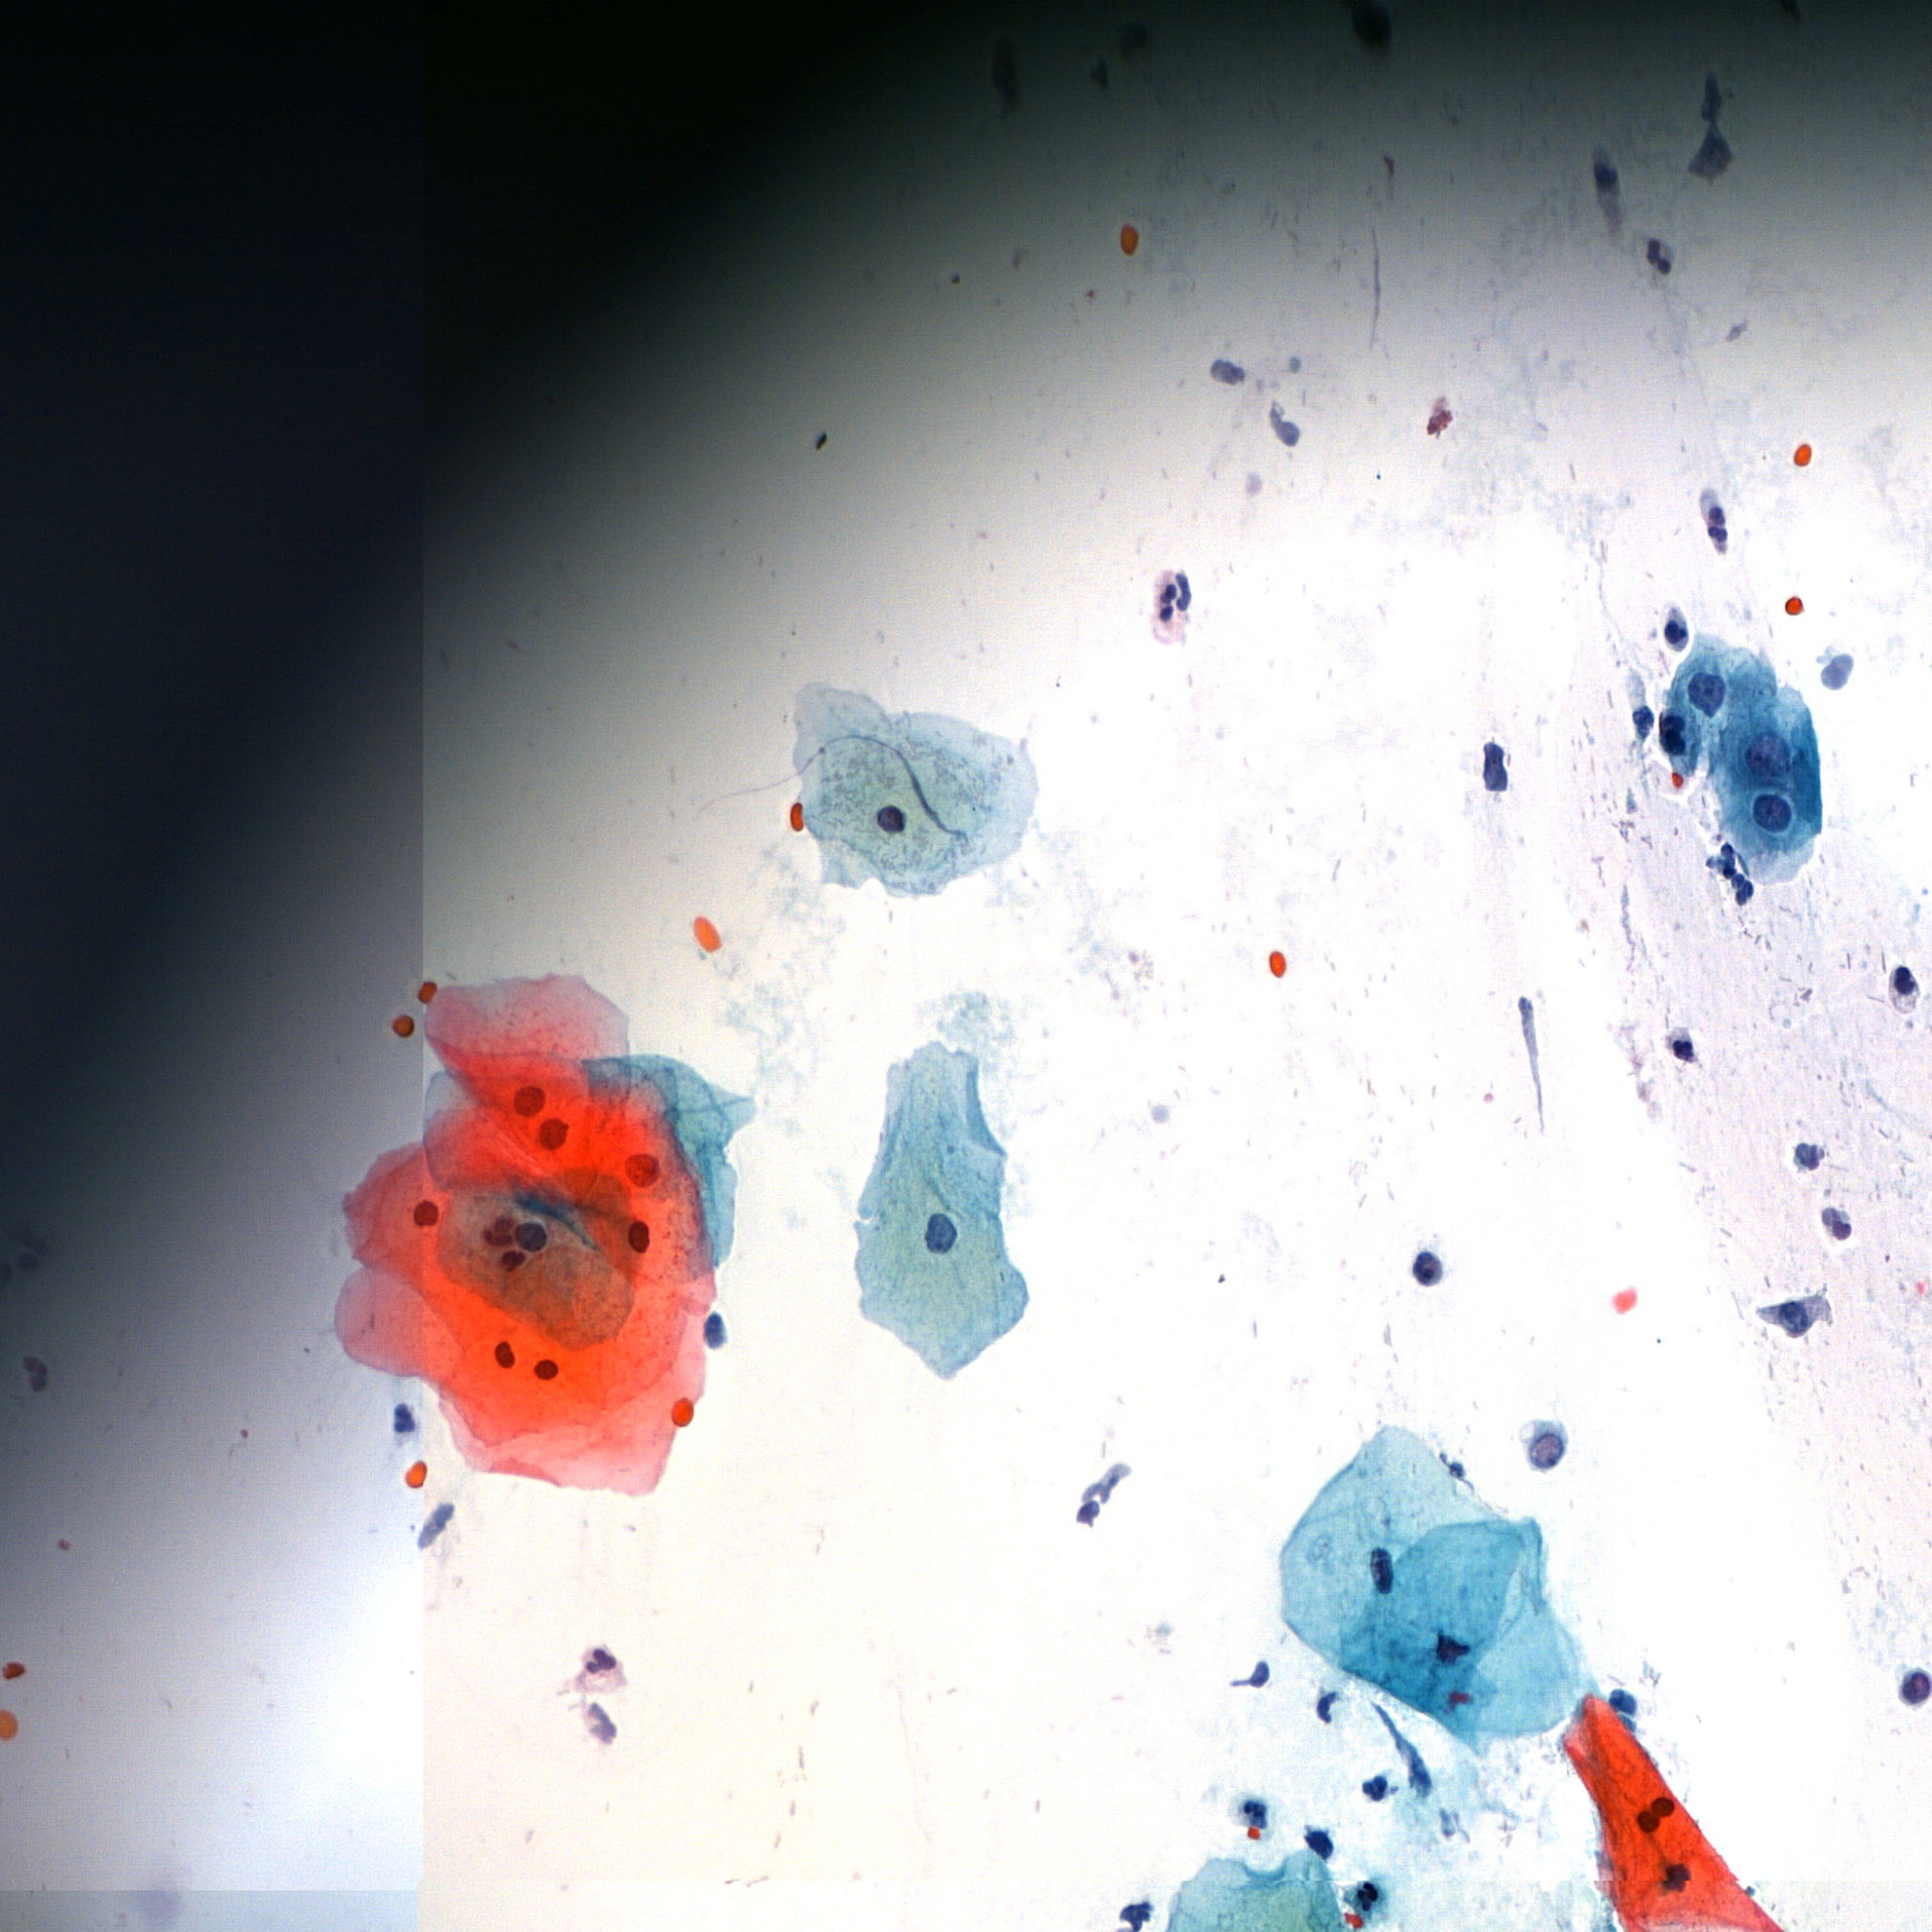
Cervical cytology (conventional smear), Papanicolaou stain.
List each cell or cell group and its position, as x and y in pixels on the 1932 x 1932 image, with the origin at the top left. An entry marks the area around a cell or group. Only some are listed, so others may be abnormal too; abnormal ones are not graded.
- x=1745, y=760: abnormal epithelial cells
- x=916, y=794: normal cells (NILM)
- x=940, y=1209: normal cells (NILM)
- x=530, y=1247: normal cells (NILM)
- x=1435, y=1584: normal cells (NILM)